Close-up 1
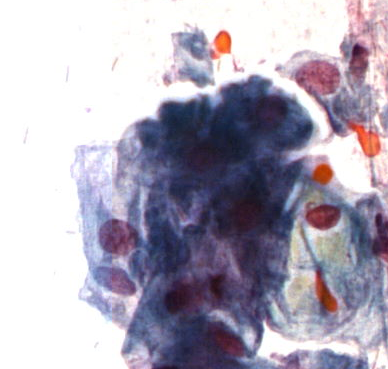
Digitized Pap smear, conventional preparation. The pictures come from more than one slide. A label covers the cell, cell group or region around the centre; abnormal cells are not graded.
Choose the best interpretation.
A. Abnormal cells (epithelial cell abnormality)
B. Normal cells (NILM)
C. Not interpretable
B. Normal cells (NILM)
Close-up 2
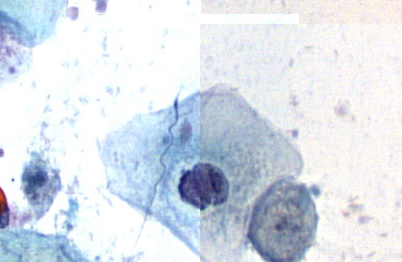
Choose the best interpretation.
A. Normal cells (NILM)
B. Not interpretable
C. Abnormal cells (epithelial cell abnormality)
C. Abnormal cells (epithelial cell abnormality)
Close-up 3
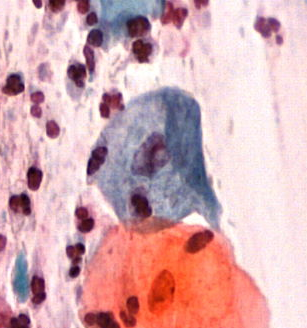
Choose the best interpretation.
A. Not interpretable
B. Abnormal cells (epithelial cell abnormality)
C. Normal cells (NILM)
C. Normal cells (NILM)